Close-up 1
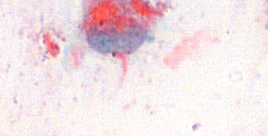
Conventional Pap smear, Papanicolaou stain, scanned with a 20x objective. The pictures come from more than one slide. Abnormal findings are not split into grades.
Classified as not interpretable.
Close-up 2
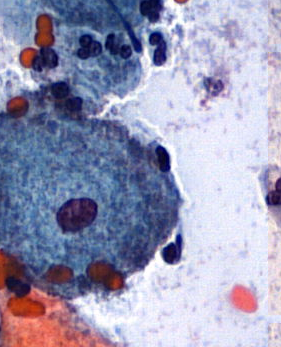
Interpretation: negative for intraepithelial lesion or malignancy (NILM).
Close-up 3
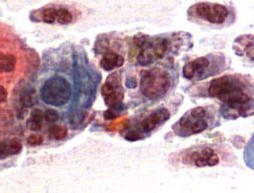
Negative for intraepithelial lesion or malignancy (NILM).
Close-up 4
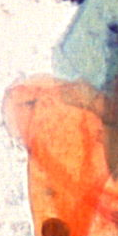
Classified as not interpretable.